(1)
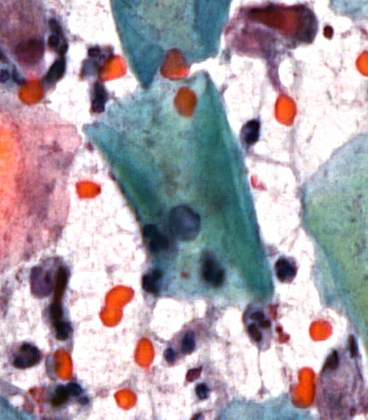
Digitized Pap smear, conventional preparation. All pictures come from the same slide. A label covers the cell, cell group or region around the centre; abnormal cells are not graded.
Read as negative for intraepithelial lesion or malignancy (NILM).
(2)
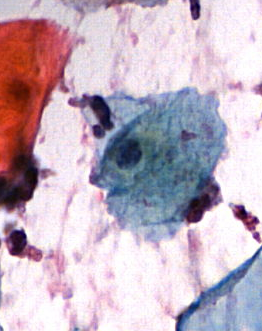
Seen here: negative for intraepithelial lesion or malignancy (NILM).